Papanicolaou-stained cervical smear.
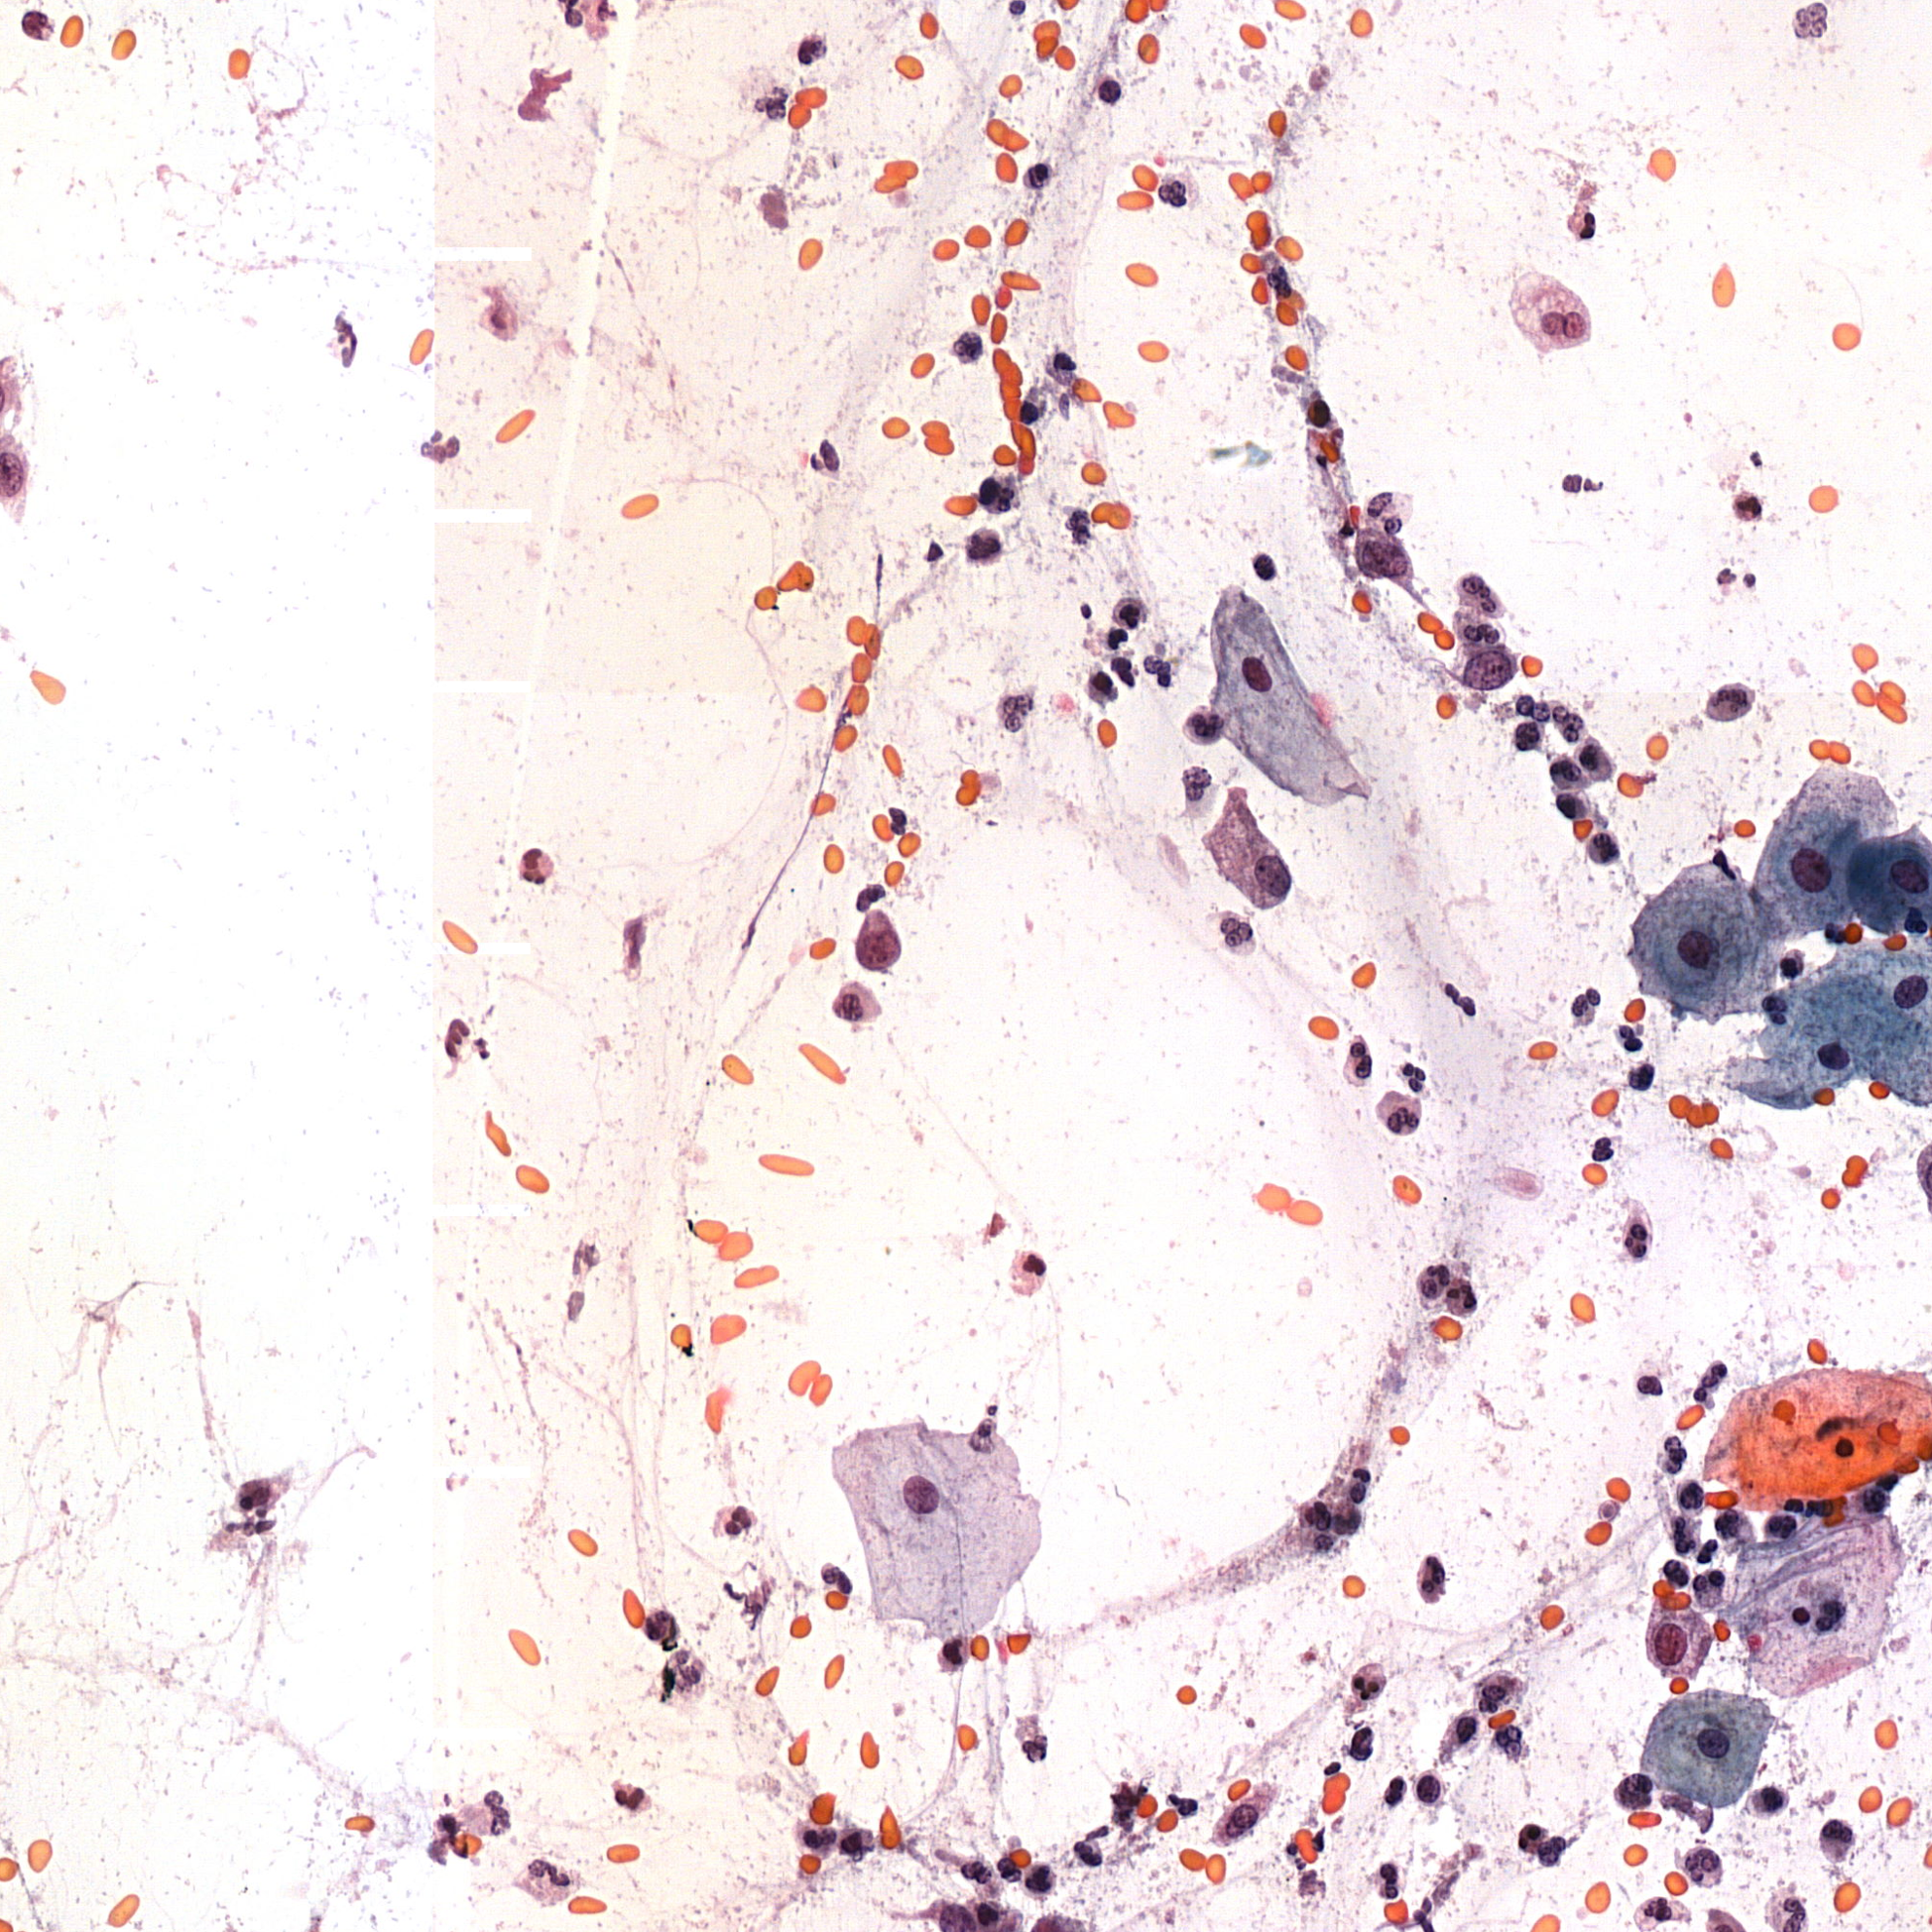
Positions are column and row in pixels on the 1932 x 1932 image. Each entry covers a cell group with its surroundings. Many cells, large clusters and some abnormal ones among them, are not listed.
Epithelial cell abnormality: column 1785, row 1532
Negative for intraepithelial lesion or malignancy (NILM): column 1248, row 676; column 932, row 1529